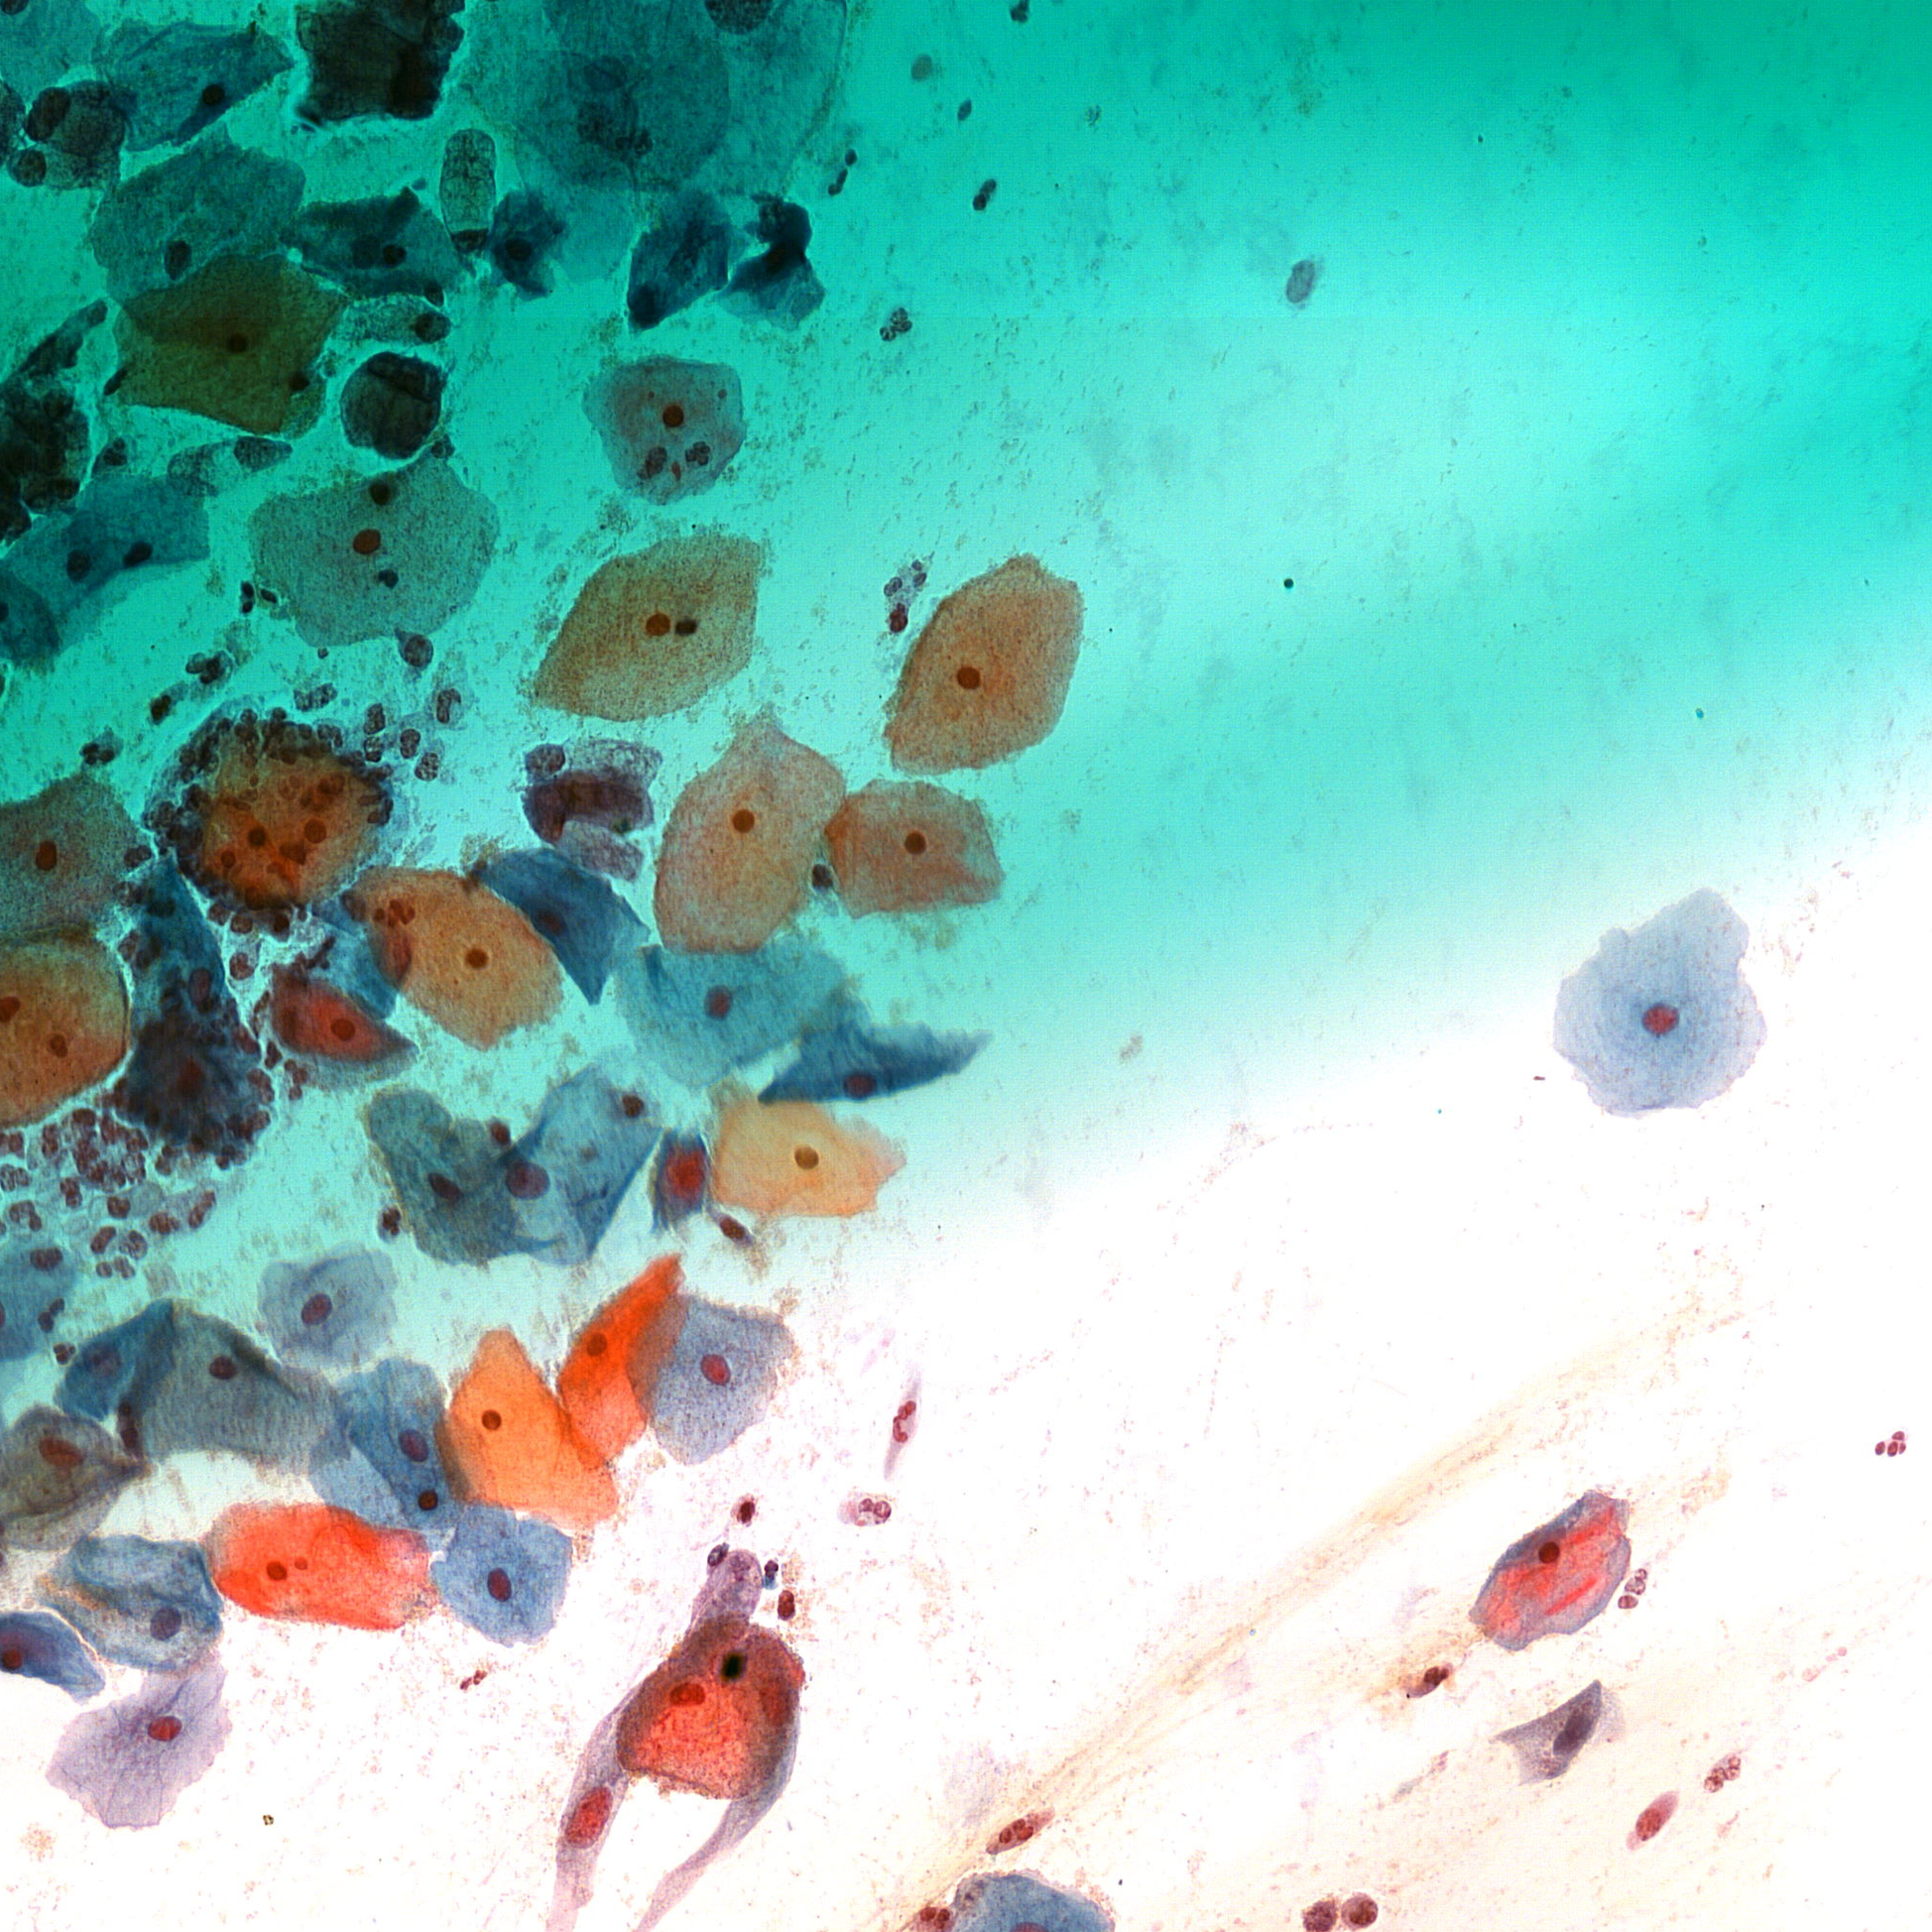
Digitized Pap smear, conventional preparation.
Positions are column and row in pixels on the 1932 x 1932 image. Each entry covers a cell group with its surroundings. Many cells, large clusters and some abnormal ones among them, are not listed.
Abnormal cells (epithelial cell abnormality): column 704, row 1717
Normal cells (NILM): column 42, row 715; column 317, row 836; column 1651, row 1015; column 157, row 1371; column 621, row 1378